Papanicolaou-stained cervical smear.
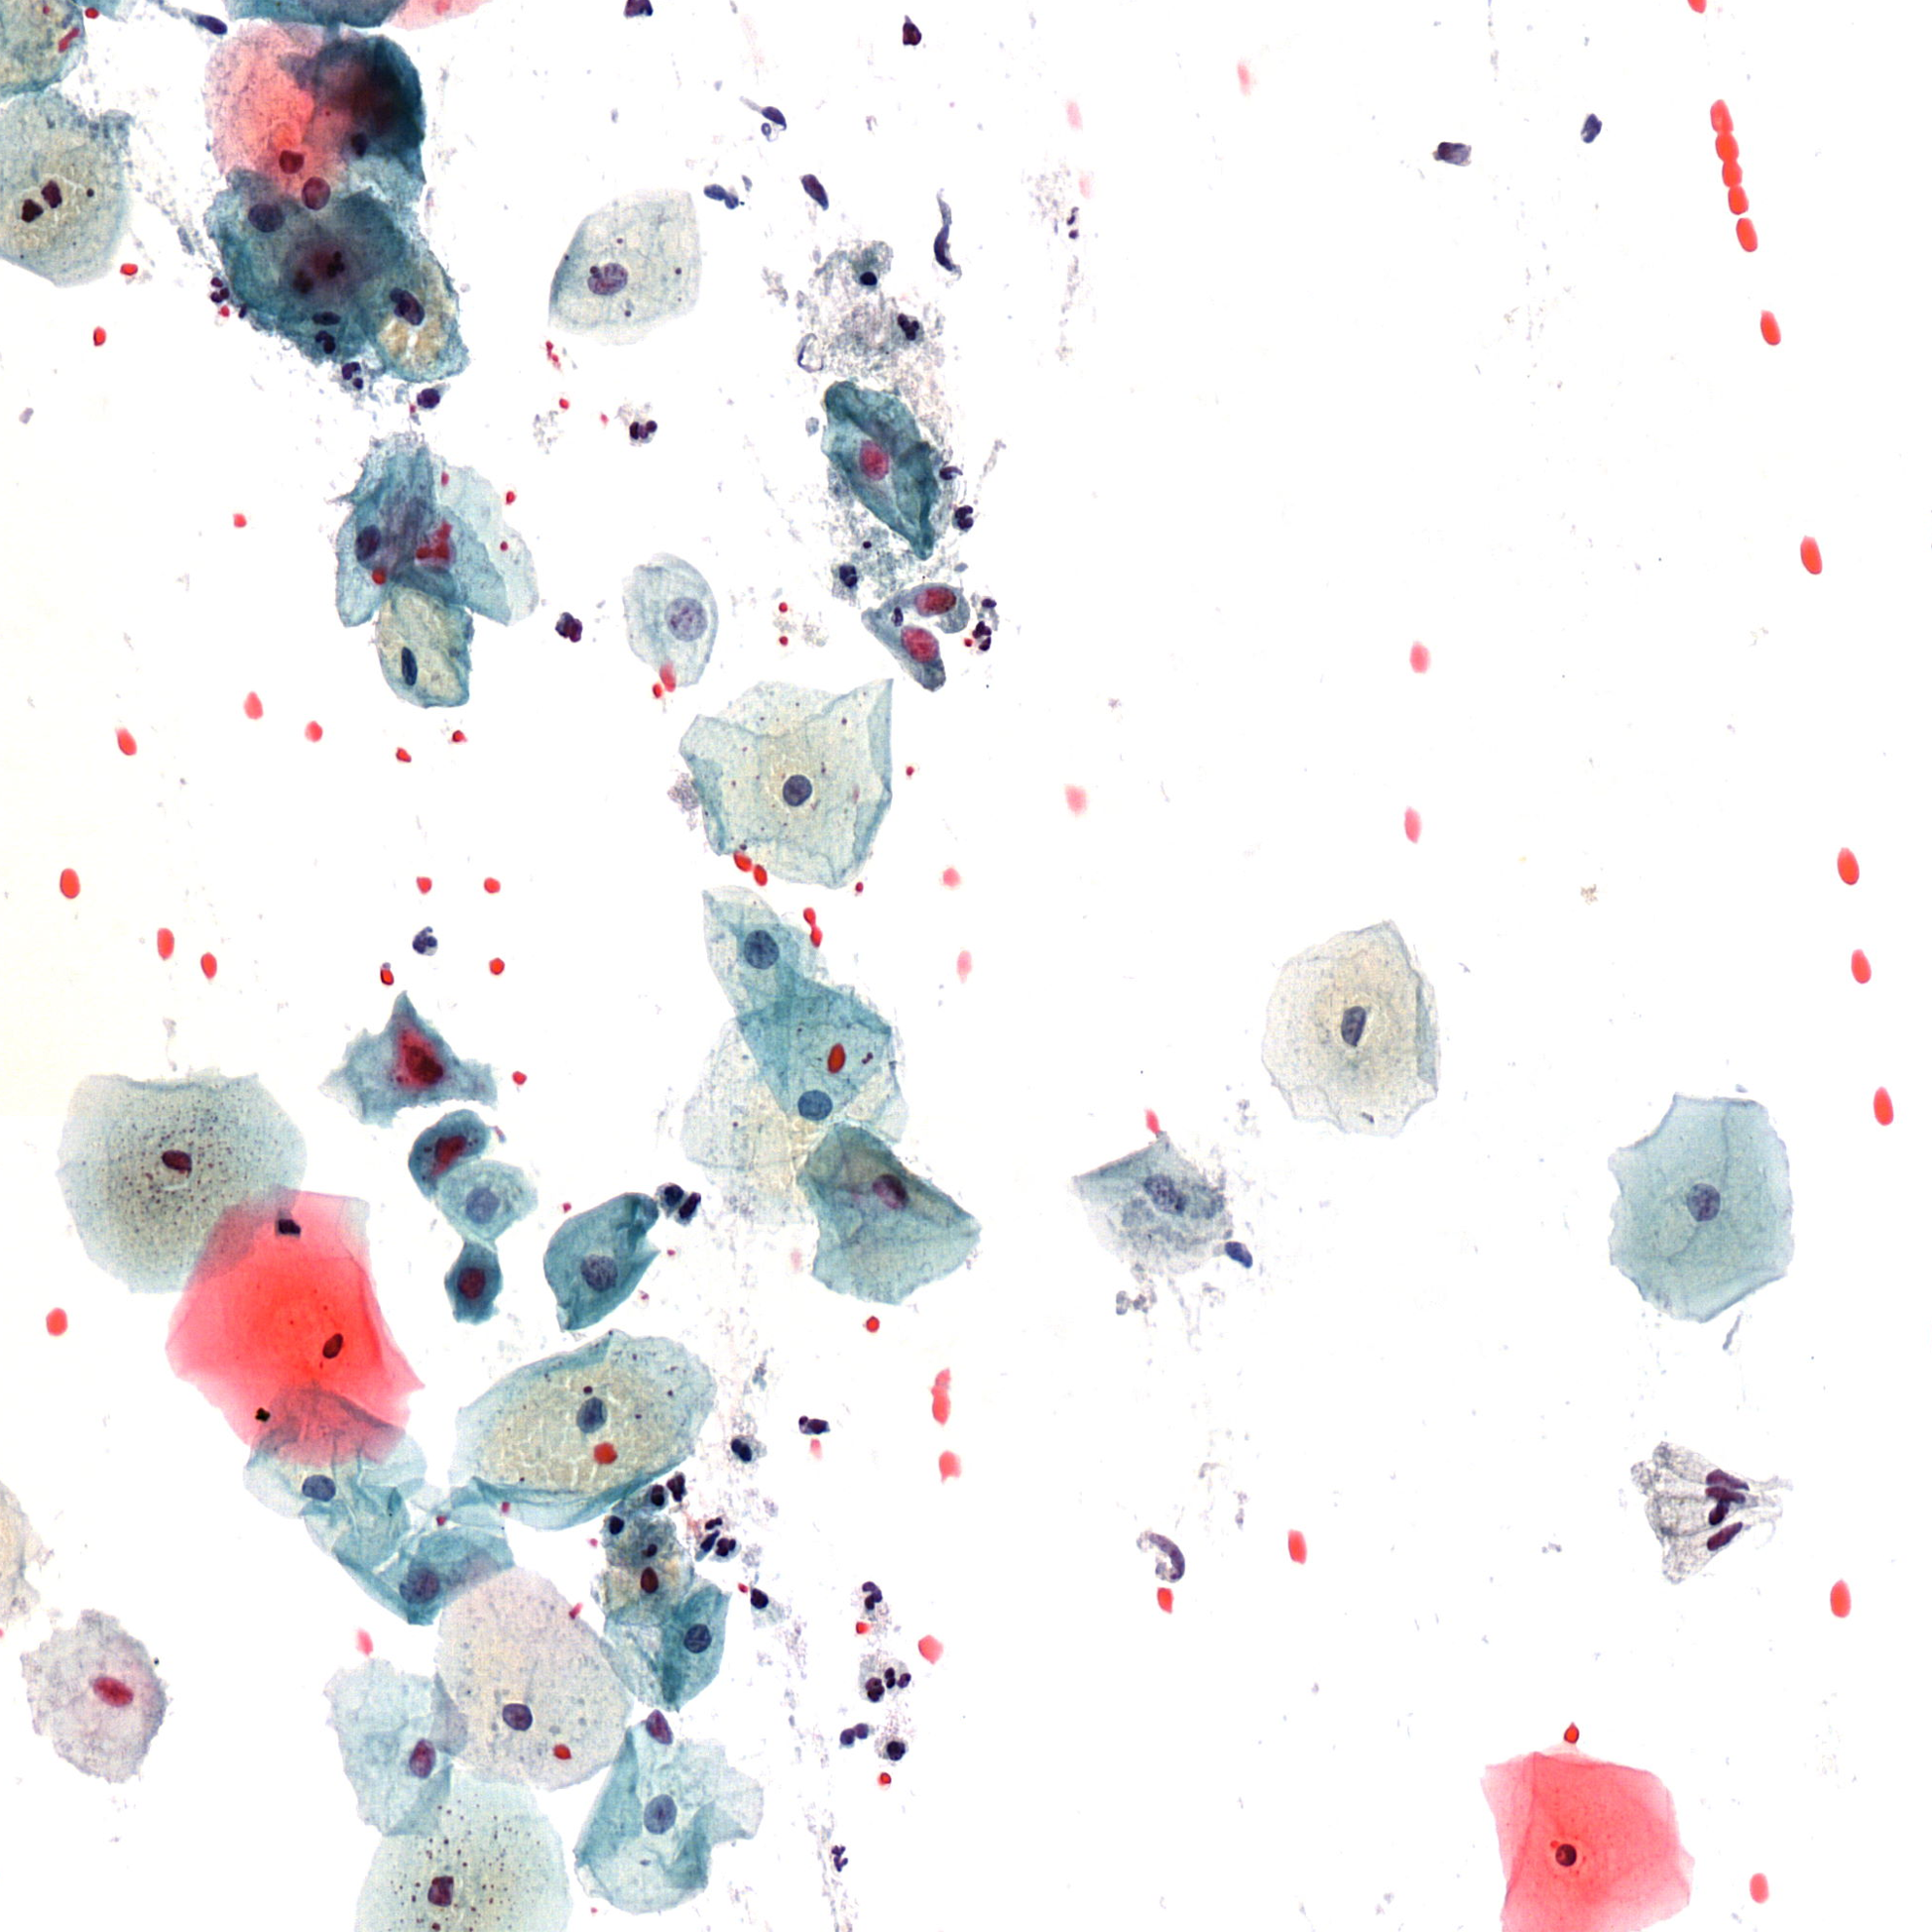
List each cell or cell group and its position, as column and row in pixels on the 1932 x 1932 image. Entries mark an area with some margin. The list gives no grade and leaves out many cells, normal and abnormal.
1. Normal cells (NILM): column 62, row 189
2. Normal cells (NILM): column 427, row 542
3. Normal cells (NILM): column 205, row 1181
4. Normal cells (NILM): column 1703, row 1207
5. Epithelial cell abnormality: column 603, row 1259
6. Normal cells (NILM): column 618, row 1428
7. Normal cells (NILM): column 89, row 1697
8. Normal cells (NILM): column 1598, row 1845